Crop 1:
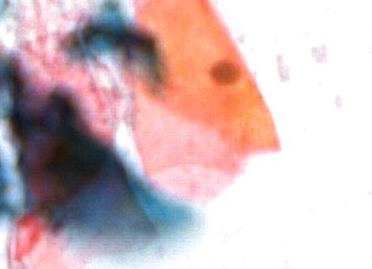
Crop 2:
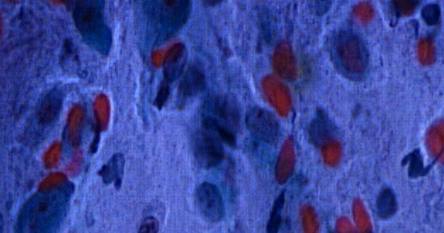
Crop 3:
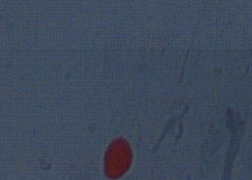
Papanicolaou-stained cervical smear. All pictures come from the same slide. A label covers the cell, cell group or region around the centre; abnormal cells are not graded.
Crop 1: no epithelial abnormality (NILM)
Crop 2: no epithelial abnormality (NILM)
Crop 3: not suitable for evaluation